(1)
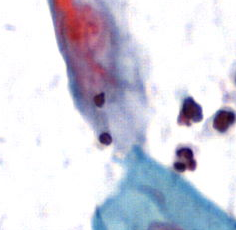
Papanicolaou-stained cervical smear.
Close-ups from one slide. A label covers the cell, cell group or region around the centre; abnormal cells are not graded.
Read as unsuitable for assessment.
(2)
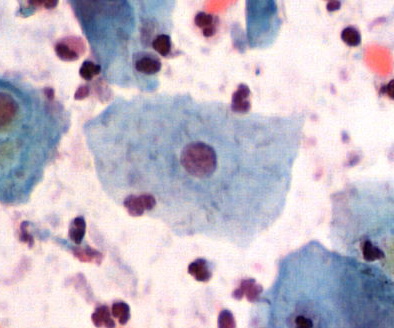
Seen here: negative for intraepithelial lesion or malignancy (NILM).